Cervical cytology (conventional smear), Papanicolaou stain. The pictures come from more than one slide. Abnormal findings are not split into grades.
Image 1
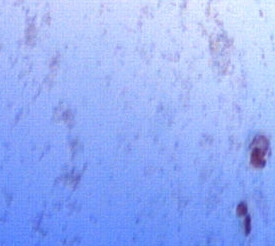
Not suitable for evaluation.
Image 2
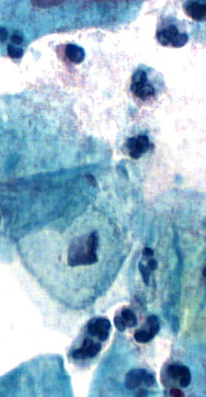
Interpretation: no epithelial abnormality (NILM).
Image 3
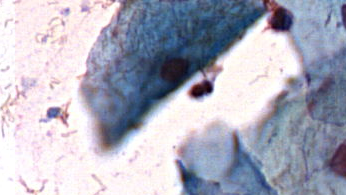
Read as no epithelial abnormality (NILM).
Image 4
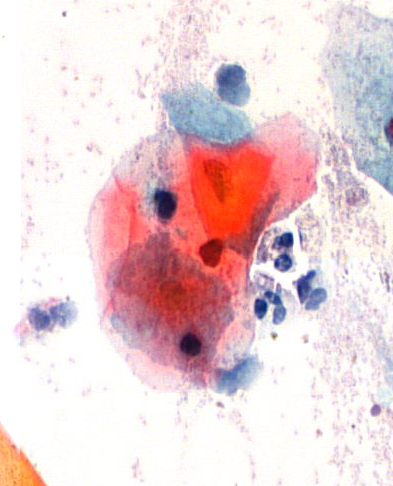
Interpretation: no epithelial abnormality (NILM).
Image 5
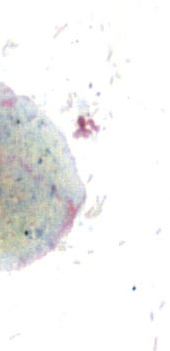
Read as not suitable for evaluation.